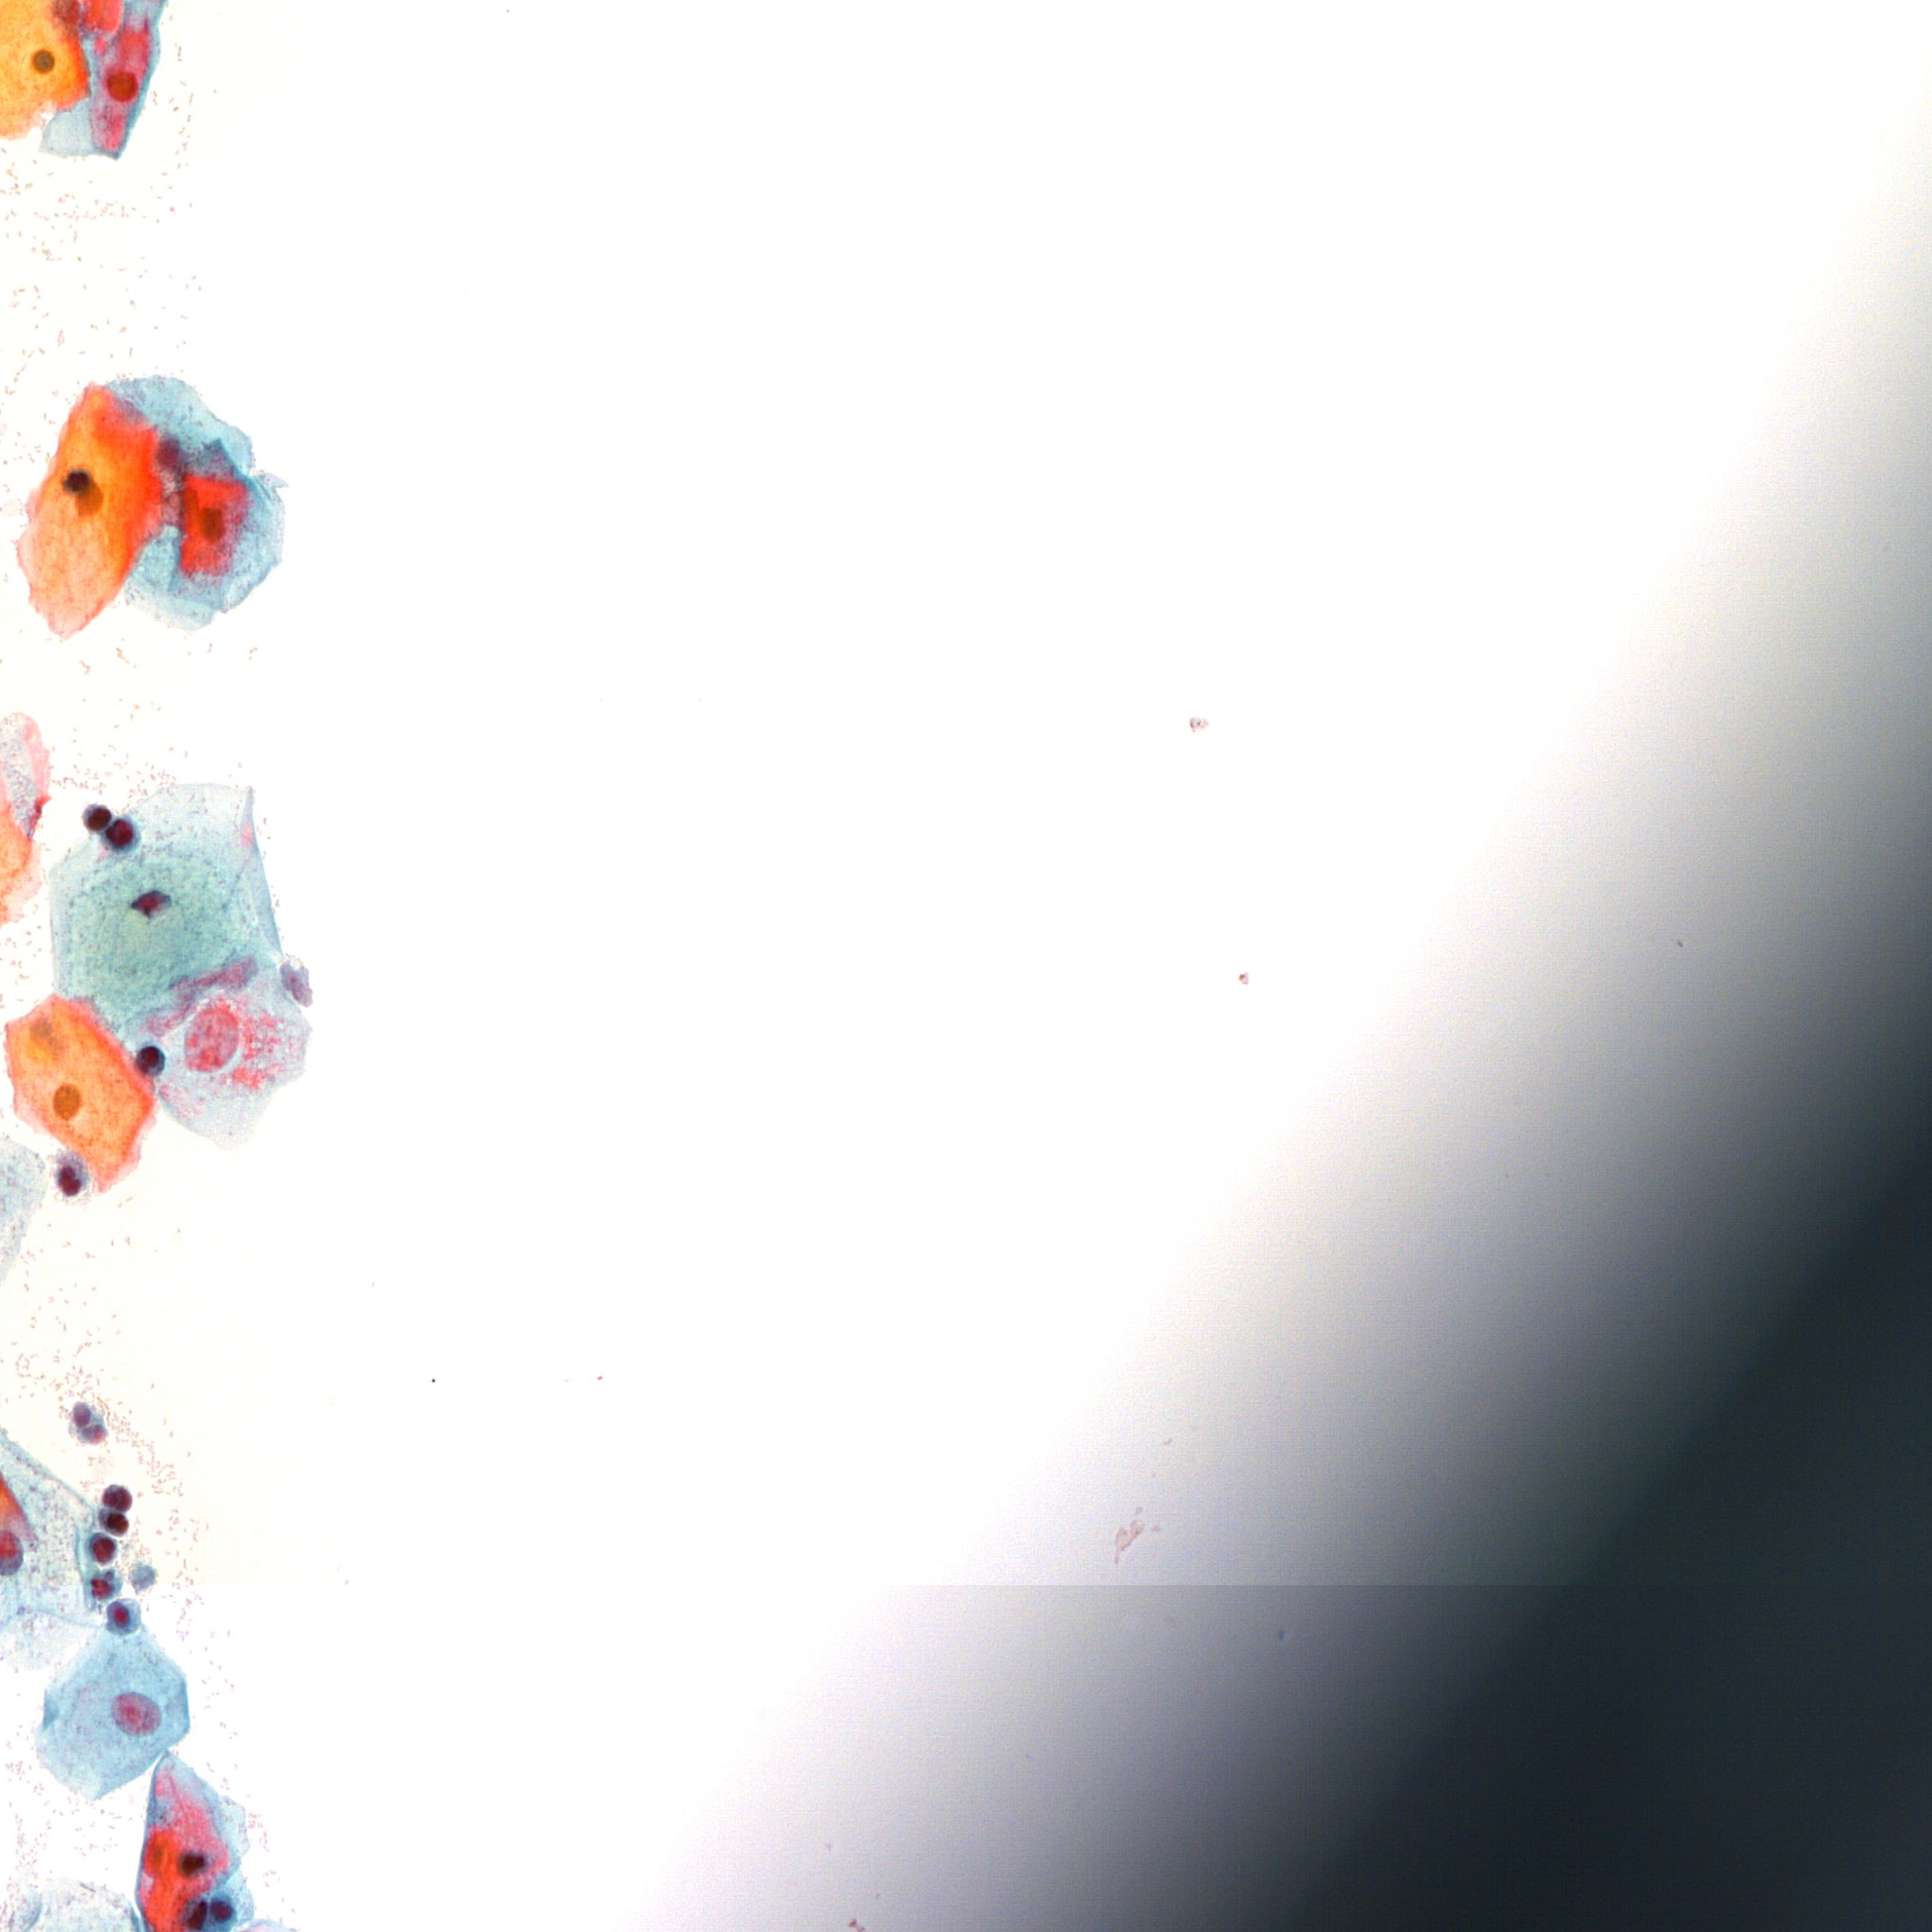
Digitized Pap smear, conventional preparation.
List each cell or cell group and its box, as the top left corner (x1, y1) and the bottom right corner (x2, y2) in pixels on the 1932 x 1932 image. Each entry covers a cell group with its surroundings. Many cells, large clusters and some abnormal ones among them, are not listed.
1. Abnormal epithelial cells: x1=0, y1=733, x2=373, y2=1164
2. Abnormal epithelial cells: x1=0, y1=917, x2=257, y2=1274
3. Abnormal epithelial cells: x1=0, y1=1537, x2=273, y2=1879